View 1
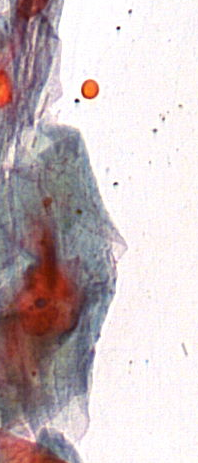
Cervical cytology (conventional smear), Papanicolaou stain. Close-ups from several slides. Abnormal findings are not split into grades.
Read as not suitable for evaluation.
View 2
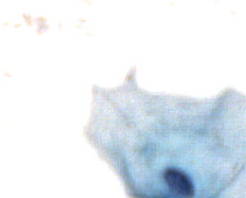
Read as not suitable for evaluation.
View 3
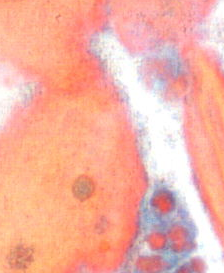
Interpretation: no epithelial abnormality (NILM).